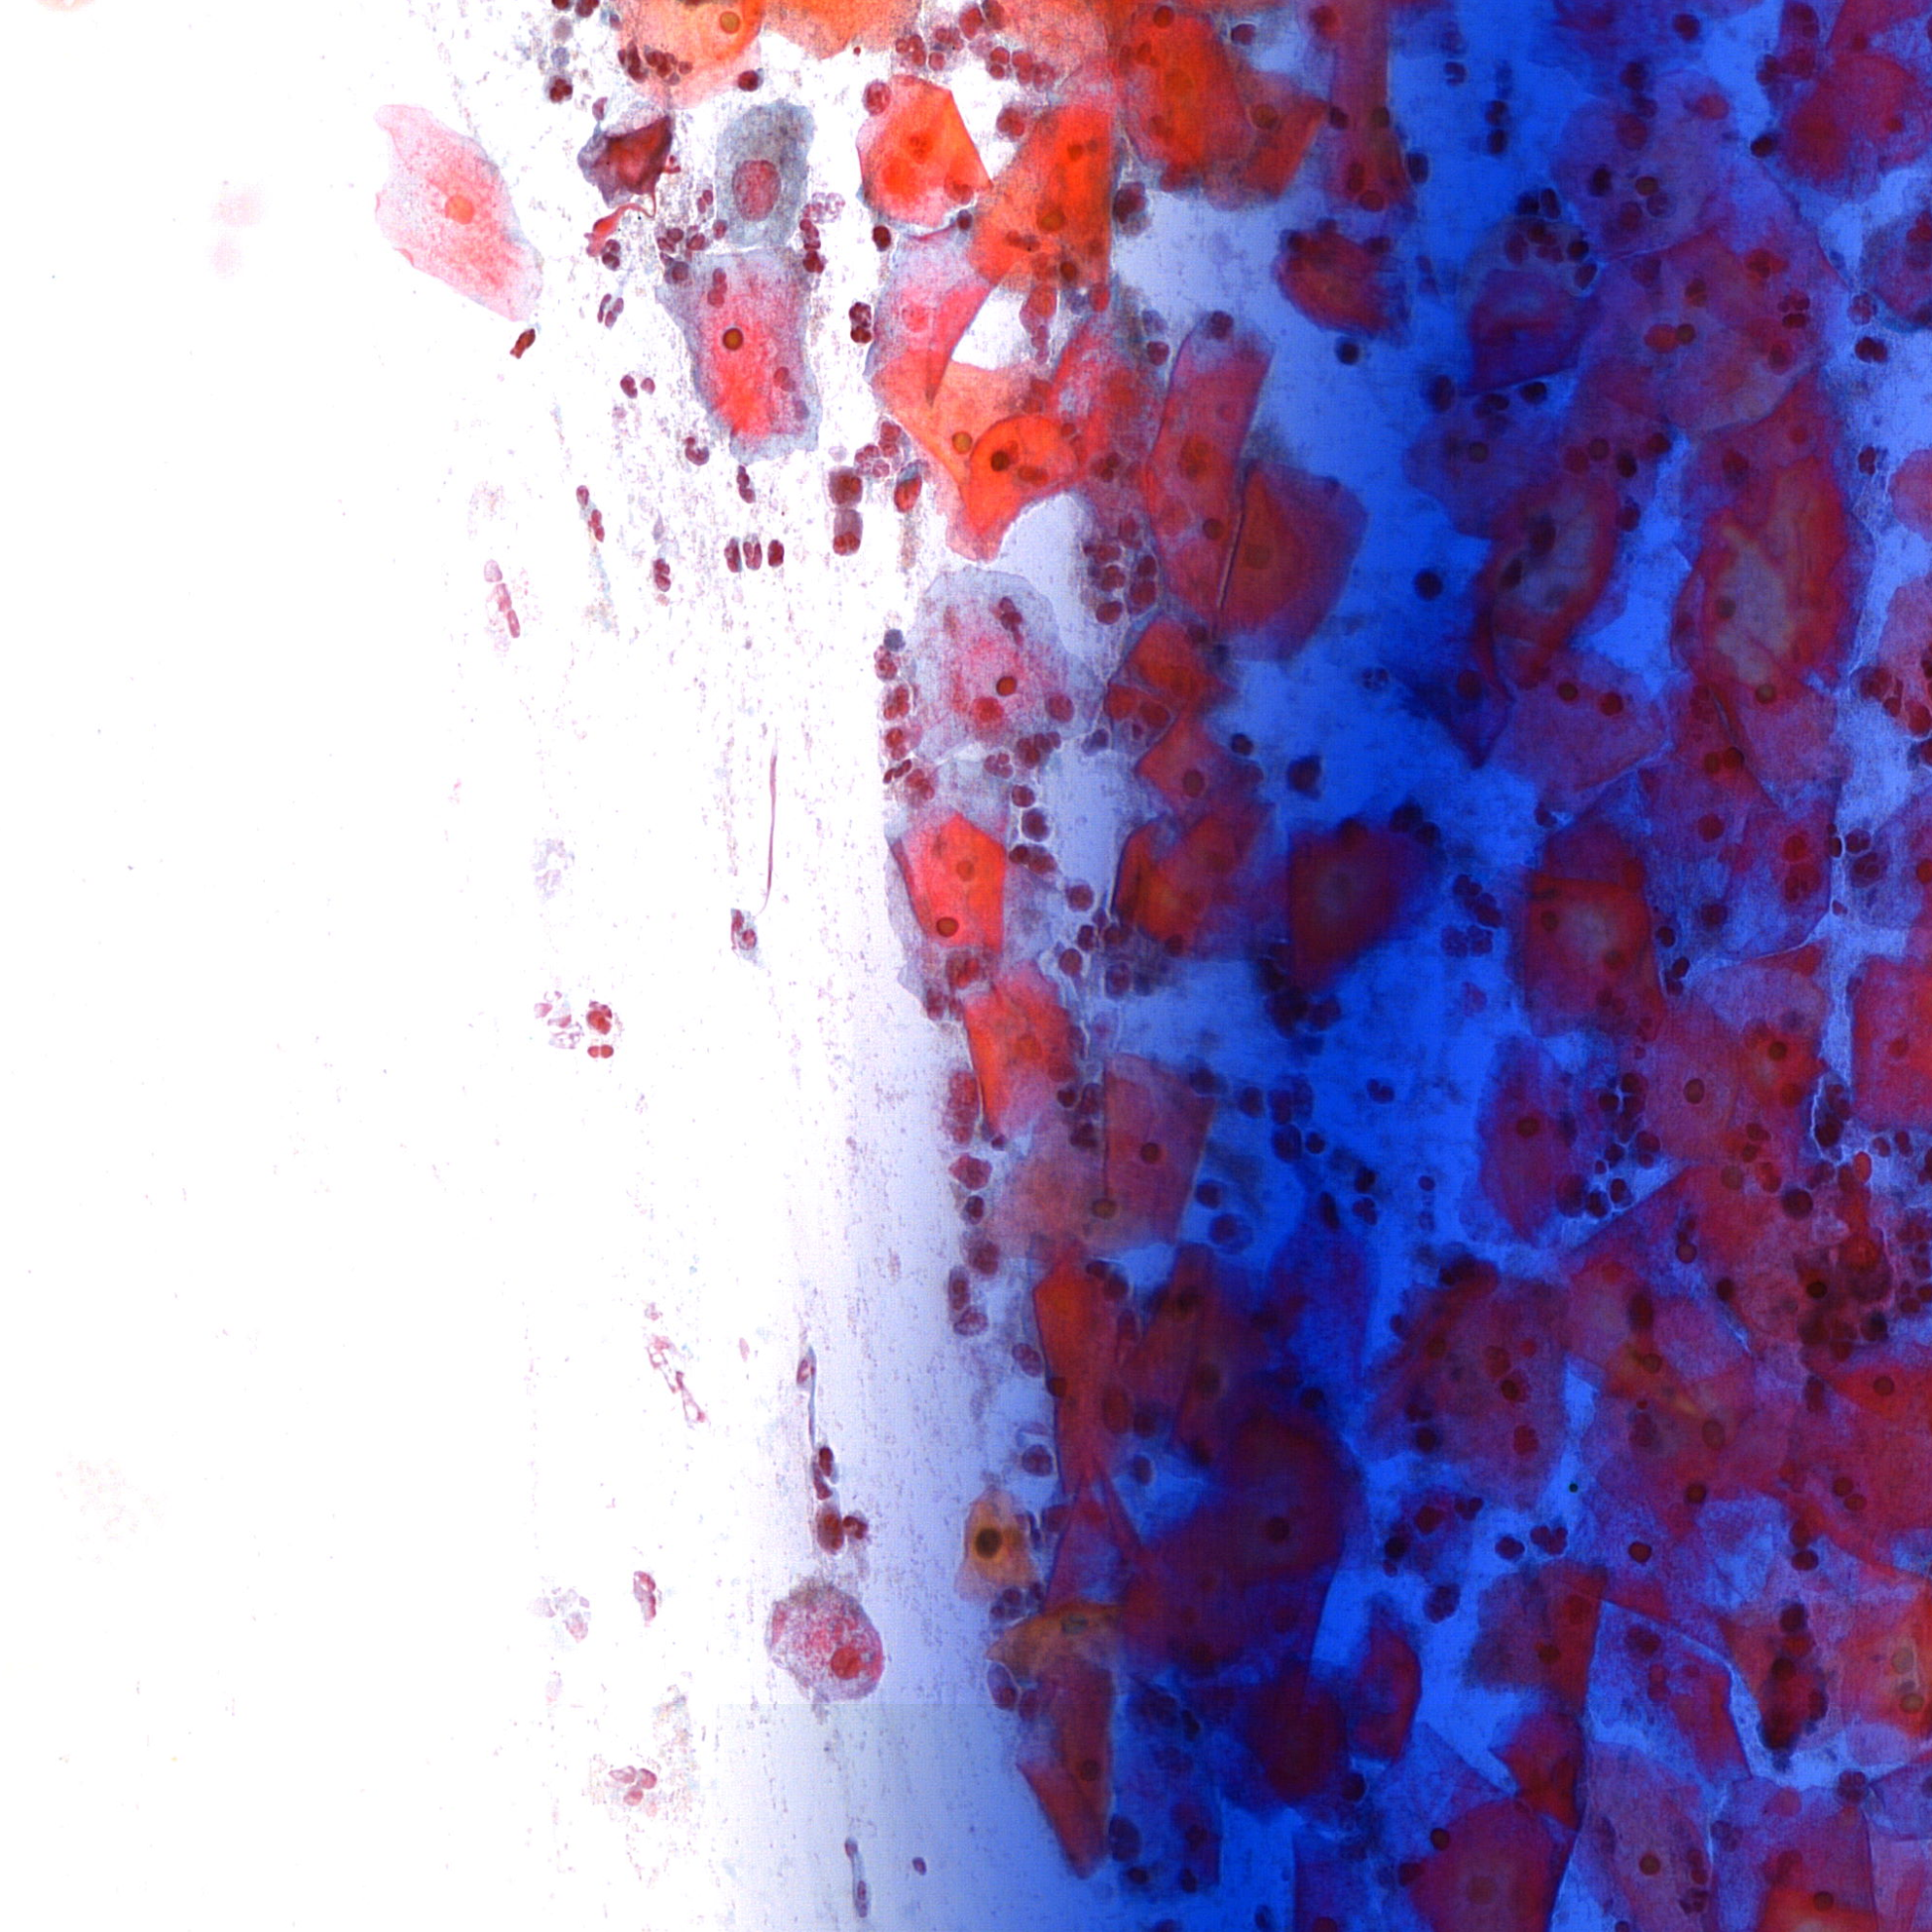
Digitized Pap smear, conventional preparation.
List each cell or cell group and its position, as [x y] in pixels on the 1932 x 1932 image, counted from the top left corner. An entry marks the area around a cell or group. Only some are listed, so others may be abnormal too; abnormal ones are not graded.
Epithelial cell abnormality: [739 299]
Negative for intraepithelial lesion or malignancy (NILM): [988 947]; [1759 1066]
Unsuitable for assessment: [1415 778]